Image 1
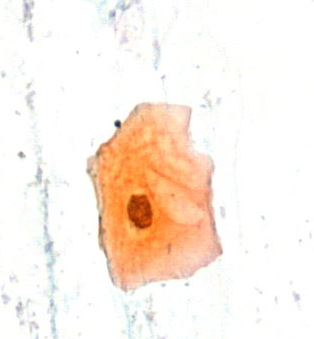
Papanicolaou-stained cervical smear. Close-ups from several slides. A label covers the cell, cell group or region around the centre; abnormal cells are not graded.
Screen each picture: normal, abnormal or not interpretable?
Classified as normal cells (NILM).
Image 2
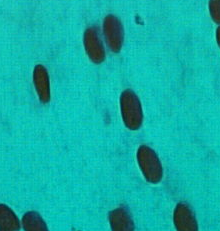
Unsuitable for assessment.
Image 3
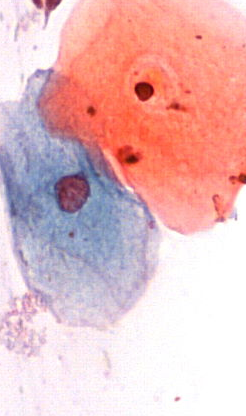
Normal cells (NILM).
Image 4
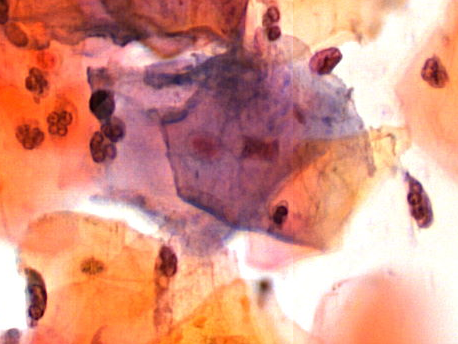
Normal cells (NILM).